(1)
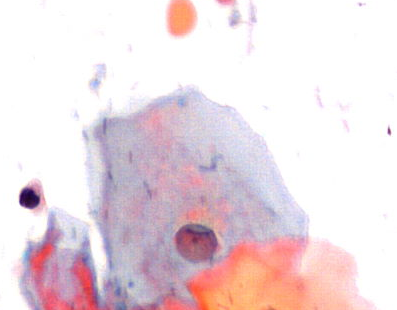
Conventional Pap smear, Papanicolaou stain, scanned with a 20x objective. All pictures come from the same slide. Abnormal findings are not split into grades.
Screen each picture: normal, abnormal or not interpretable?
Read as normal cells (NILM).
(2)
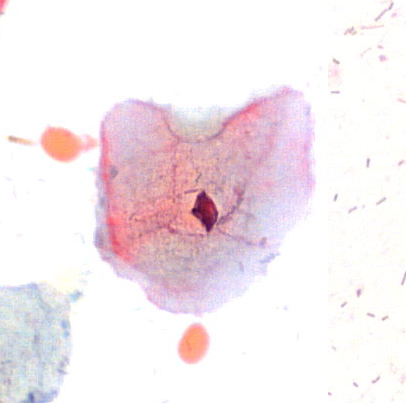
Classified as normal cells (NILM).
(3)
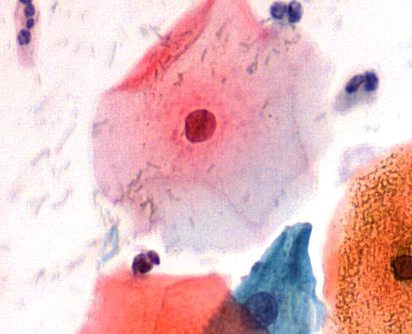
Normal cells (NILM).
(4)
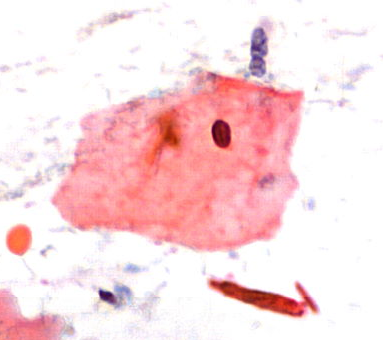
Seen here: normal cells (NILM).